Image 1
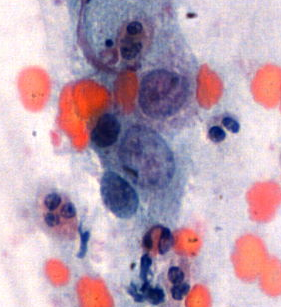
Digitized Pap smear, conventional preparation.
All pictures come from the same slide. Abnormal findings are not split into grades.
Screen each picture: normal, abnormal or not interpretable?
Abnormal cells (epithelial cell abnormality).
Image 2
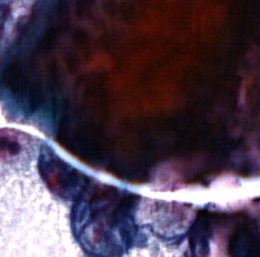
Interpretation: abnormal cells (epithelial cell abnormality).
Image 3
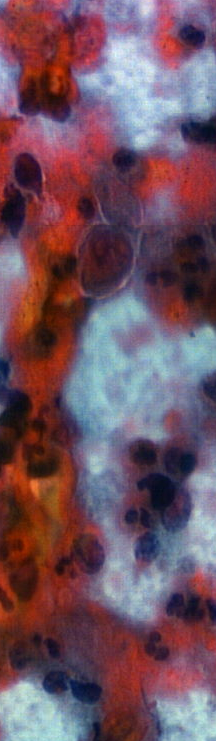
Classified as abnormal cells (epithelial cell abnormality).
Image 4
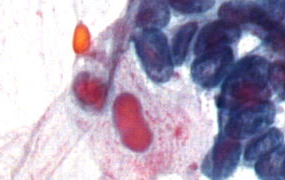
Abnormal cells (epithelial cell abnormality).